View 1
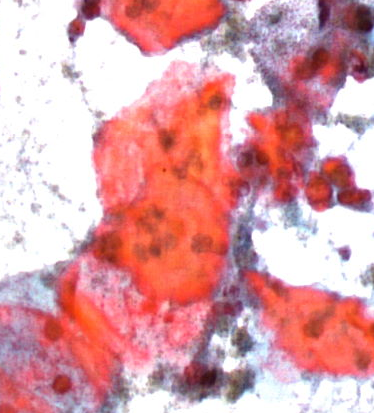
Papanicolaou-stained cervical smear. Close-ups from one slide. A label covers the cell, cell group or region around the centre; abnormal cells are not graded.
Screening result: normal, NILM
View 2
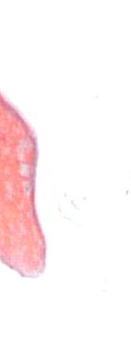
Screening result: not suitable for evaluation
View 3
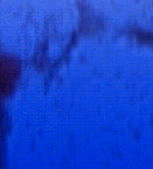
Screening result: not suitable for evaluation
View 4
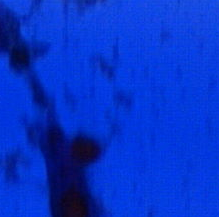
Screening result: not suitable for evaluation
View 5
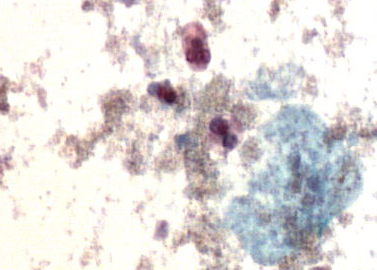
Screening result: not suitable for evaluation